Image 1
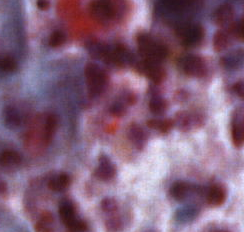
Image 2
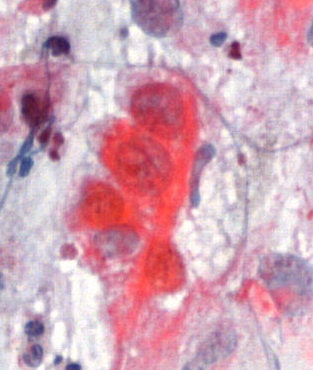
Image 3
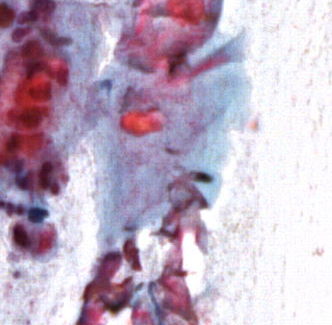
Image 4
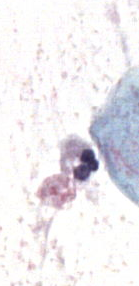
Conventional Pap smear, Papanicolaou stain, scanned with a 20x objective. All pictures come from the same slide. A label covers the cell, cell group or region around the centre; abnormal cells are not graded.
Image 1: unsuitable for assessment
Image 2: abnormal epithelial cells
Image 3: unsuitable for assessment
Image 4: unsuitable for assessment